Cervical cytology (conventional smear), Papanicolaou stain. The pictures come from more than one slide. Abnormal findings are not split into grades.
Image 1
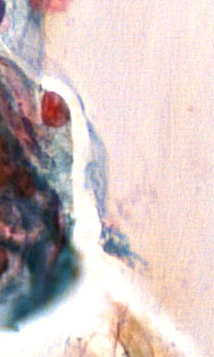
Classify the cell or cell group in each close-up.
Seen here: not suitable for evaluation.
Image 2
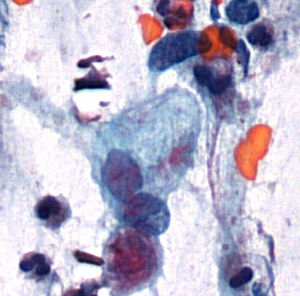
Abnormal epithelial cells.
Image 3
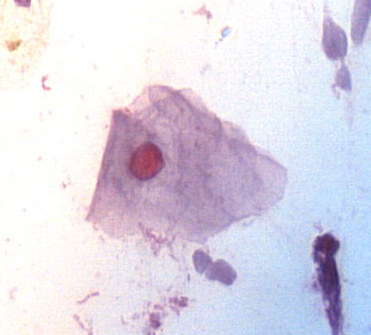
Seen here: normal cells (NILM).
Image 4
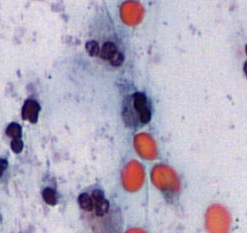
Interpretation: not suitable for evaluation.